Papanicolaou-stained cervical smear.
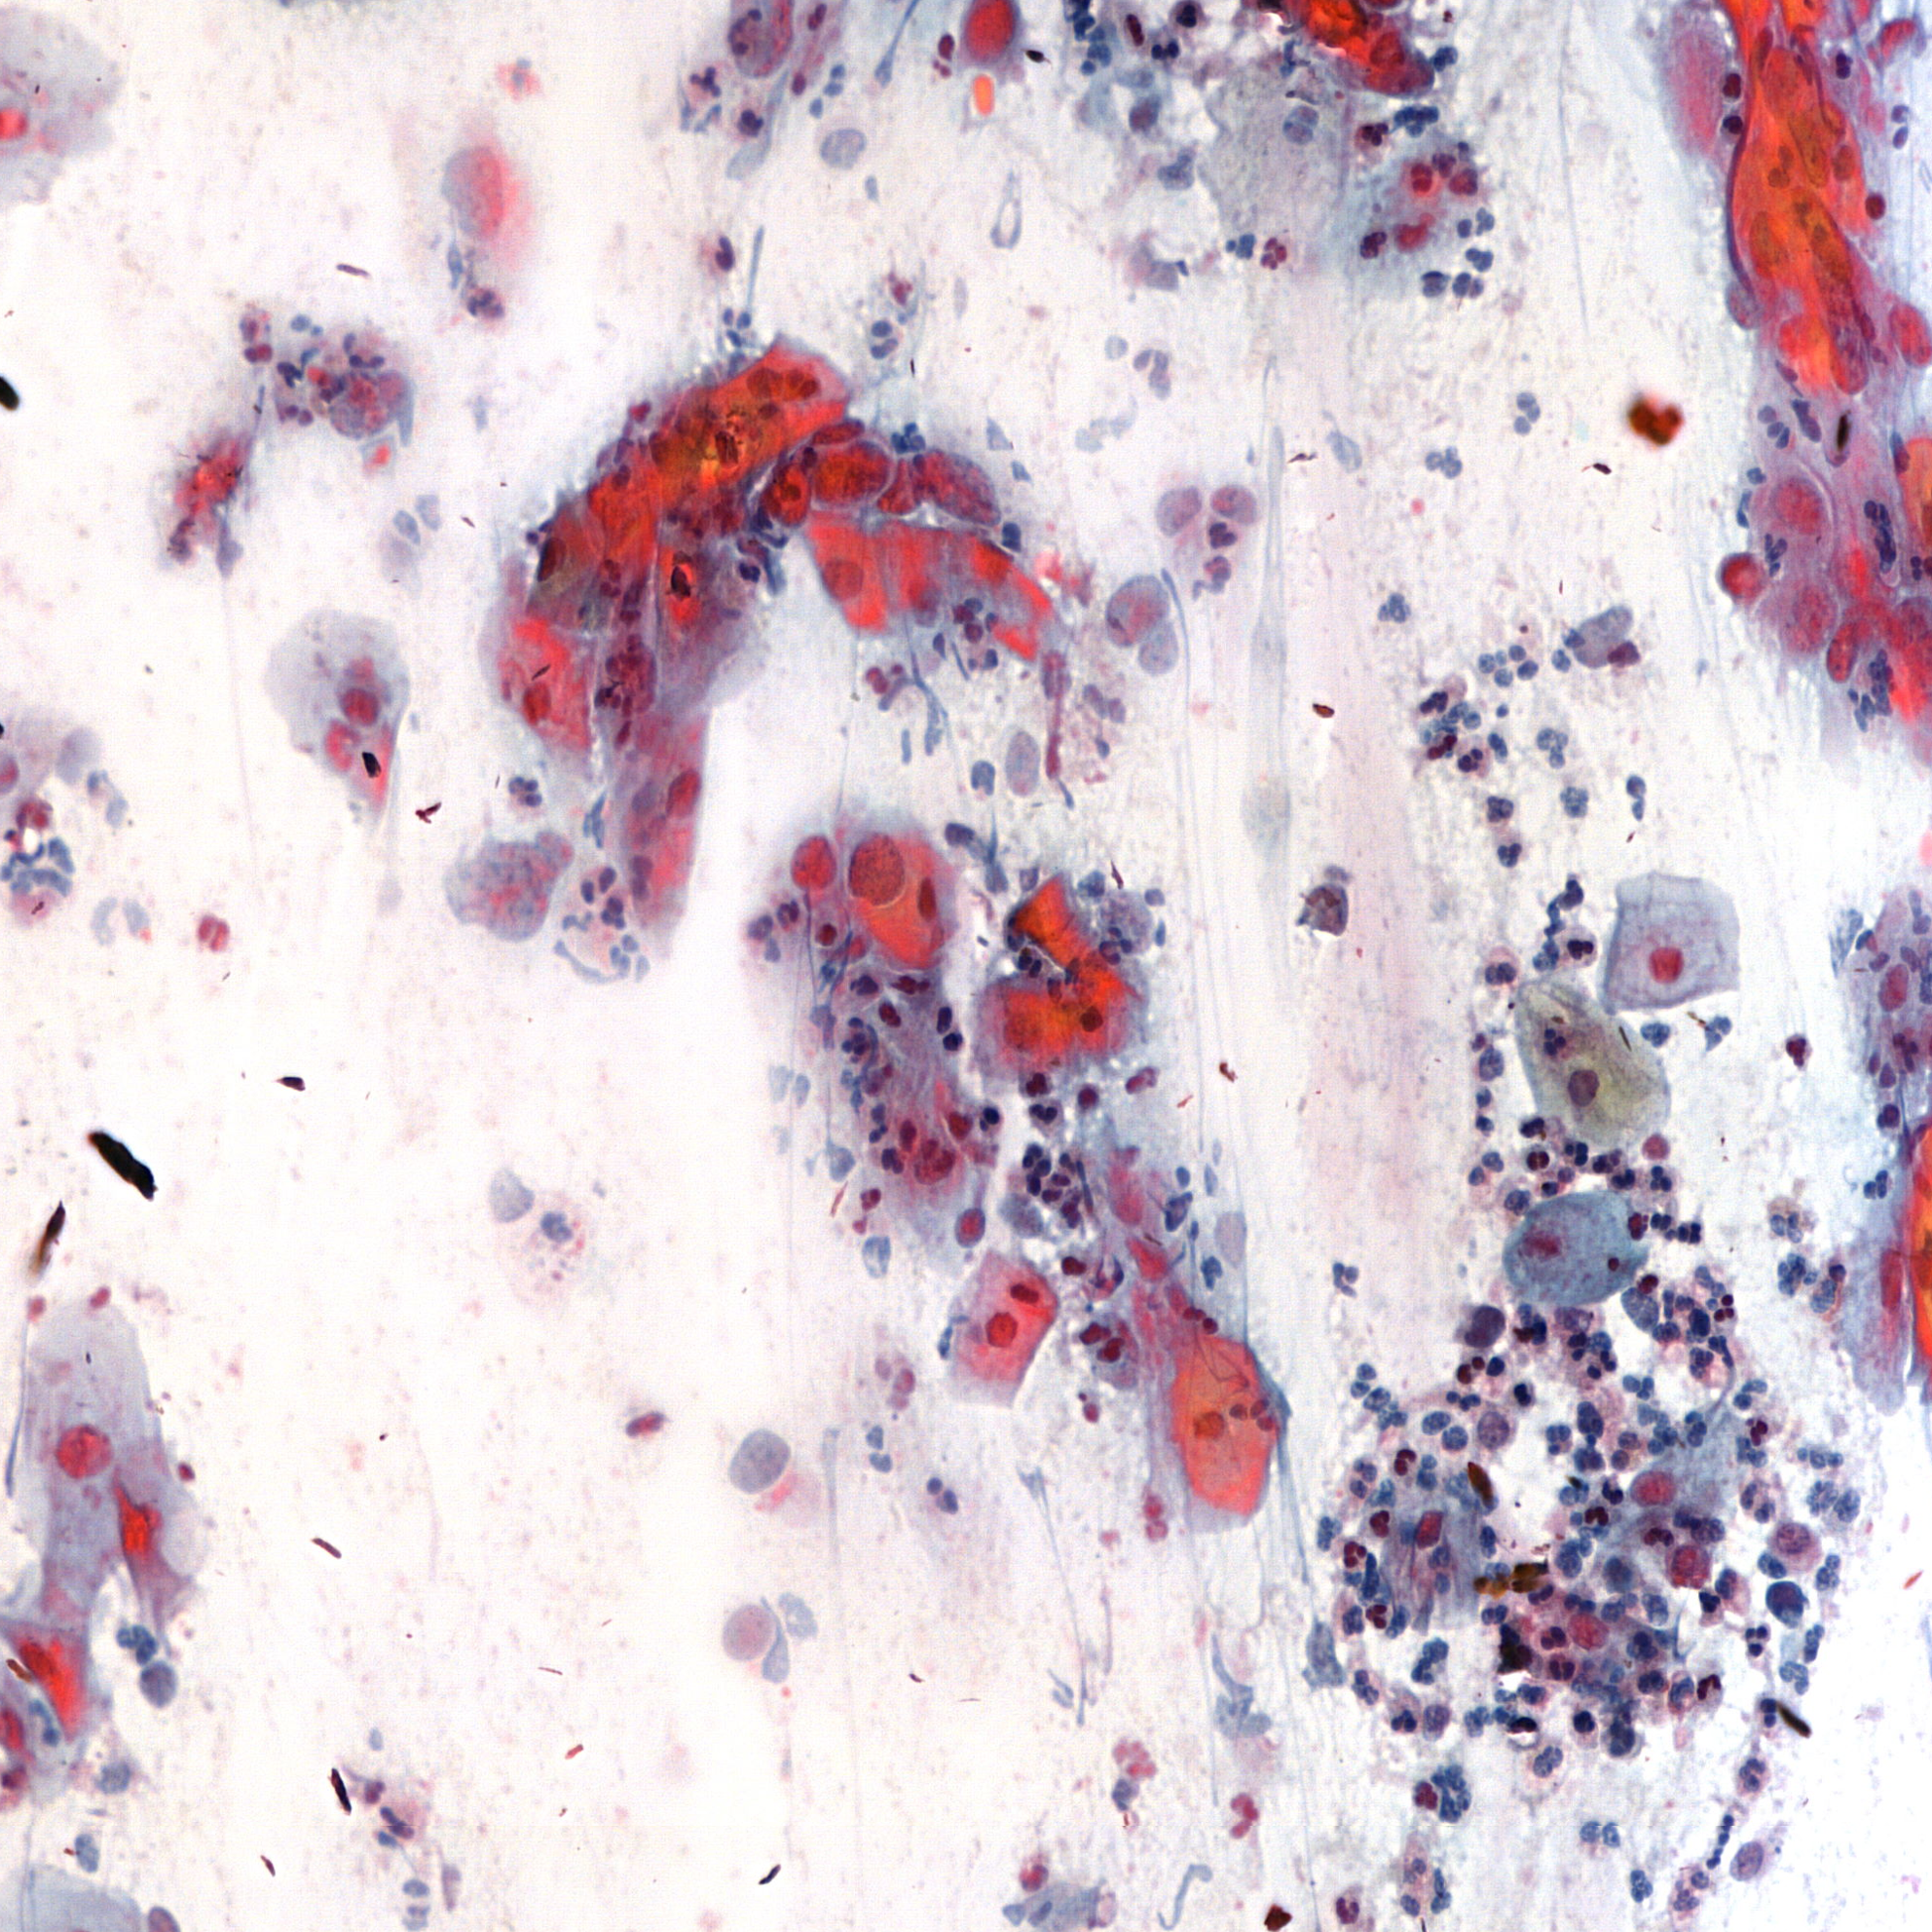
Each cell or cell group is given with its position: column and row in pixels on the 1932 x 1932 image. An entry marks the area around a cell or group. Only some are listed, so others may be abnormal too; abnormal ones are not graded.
- column 1750, row 223: abnormal epithelial cells
- column 1673, row 931: normal cells (NILM)
- column 930, row 941: abnormal epithelial cells
- column 1594, row 1074: normal cells (NILM)
- column 1574, row 1254: normal cells (NILM)
- column 1898, row 1289: not interpretable
- column 1191, row 1398: normal cells (NILM)
- column 54, row 1583: not interpretable
- column 1632, row 1669: not interpretable